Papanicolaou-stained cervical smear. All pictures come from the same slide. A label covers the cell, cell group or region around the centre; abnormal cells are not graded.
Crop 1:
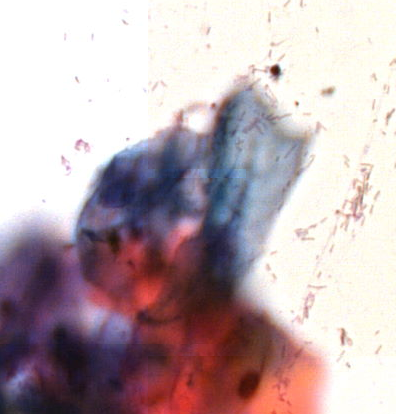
Unsuitable for assessment.
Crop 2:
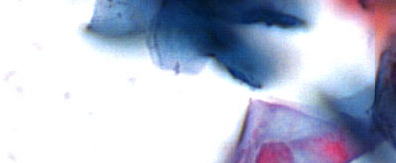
Read as unsuitable for assessment.
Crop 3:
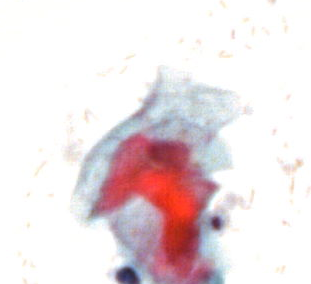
Classified as unsuitable for assessment.
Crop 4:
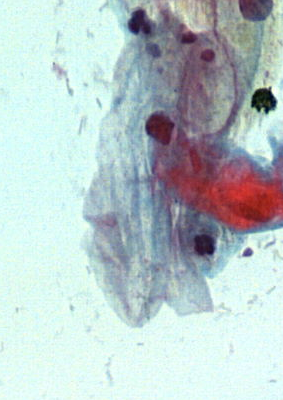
Read as no epithelial abnormality (NILM).